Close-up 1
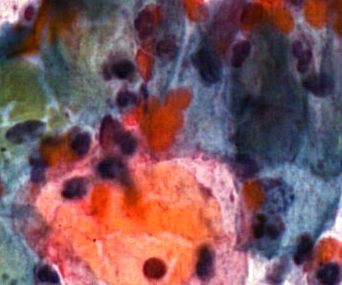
Cervical cytology (conventional smear), Papanicolaou stain.
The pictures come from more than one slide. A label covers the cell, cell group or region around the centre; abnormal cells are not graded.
Interpretation: negative for intraepithelial lesion or malignancy (NILM).
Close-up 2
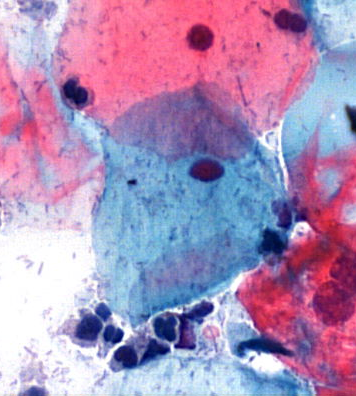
Read as negative for intraepithelial lesion or malignancy (NILM).
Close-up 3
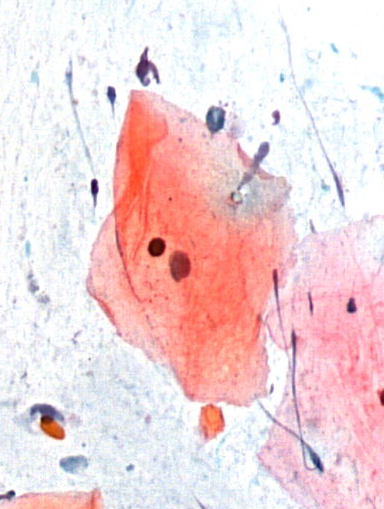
Read as negative for intraepithelial lesion or malignancy (NILM).
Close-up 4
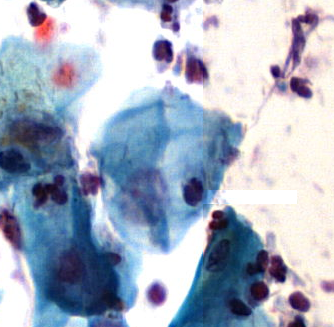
Classified as negative for intraepithelial lesion or malignancy (NILM).
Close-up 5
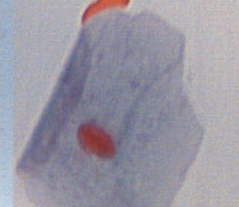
Interpretation: negative for intraepithelial lesion or malignancy (NILM).